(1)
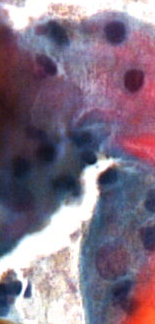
Digitized Pap smear, conventional preparation.
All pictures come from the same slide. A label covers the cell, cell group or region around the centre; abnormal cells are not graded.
Classified as normal cells (NILM).
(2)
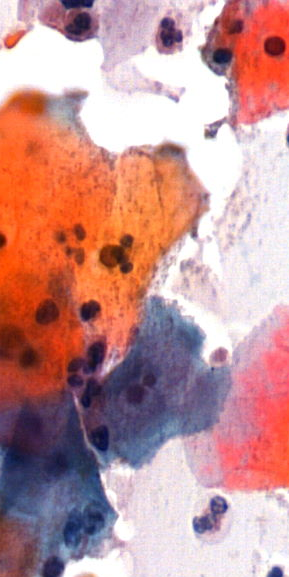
Interpretation: normal cells (NILM).
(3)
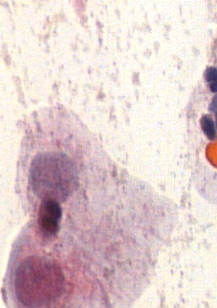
Seen here: abnormal cells (epithelial cell abnormality).
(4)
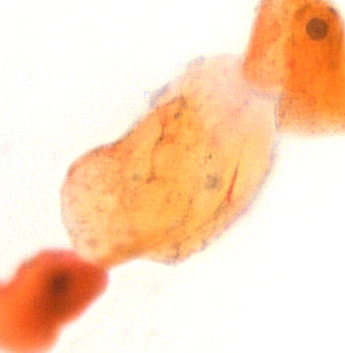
Read as normal cells (NILM).
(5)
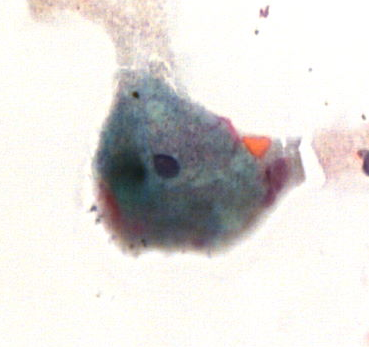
Seen here: normal cells (NILM).